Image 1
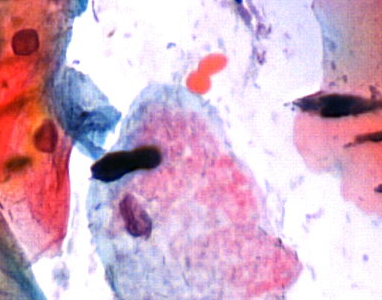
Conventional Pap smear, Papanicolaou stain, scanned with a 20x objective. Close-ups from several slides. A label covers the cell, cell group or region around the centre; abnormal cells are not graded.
{"screening_result": "normal cells (NILM)"}
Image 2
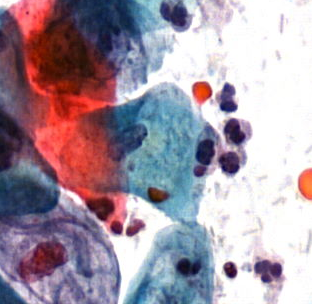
{"screening_result": "abnormal cells (epithelial cell abnormality)"}
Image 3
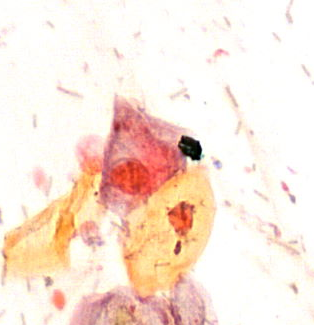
{"screening_result": "normal cells (NILM)"}
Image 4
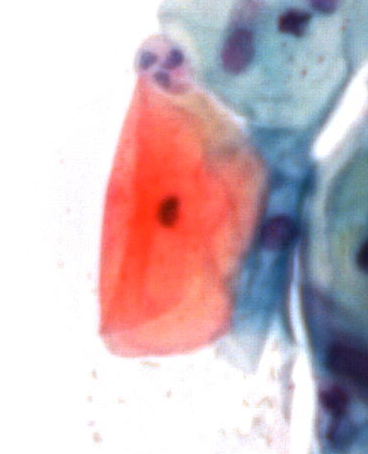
{"screening_result": "not interpretable"}
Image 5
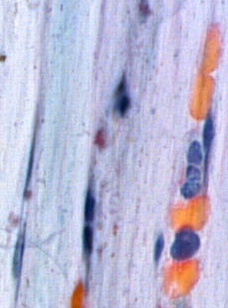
{"screening_result": "not interpretable"}
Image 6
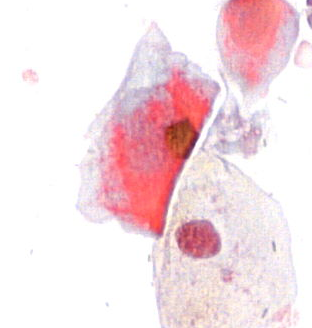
{"screening_result": "abnormal cells (epithelial cell abnormality)"}